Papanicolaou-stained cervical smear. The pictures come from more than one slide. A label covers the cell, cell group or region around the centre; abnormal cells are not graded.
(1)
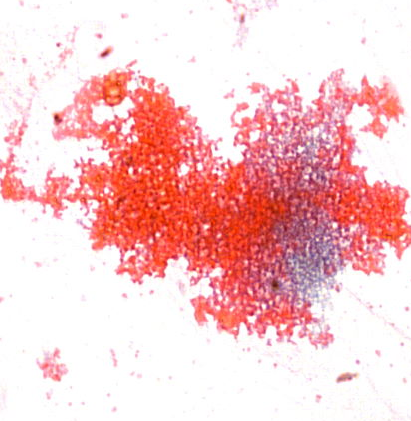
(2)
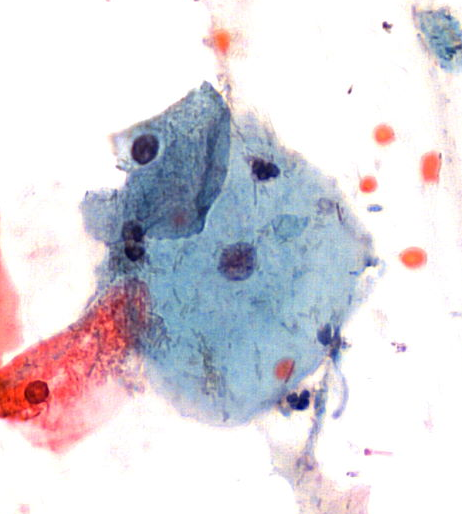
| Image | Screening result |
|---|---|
| 1 | not interpretable |
| 2 | normal cells (NILM) |